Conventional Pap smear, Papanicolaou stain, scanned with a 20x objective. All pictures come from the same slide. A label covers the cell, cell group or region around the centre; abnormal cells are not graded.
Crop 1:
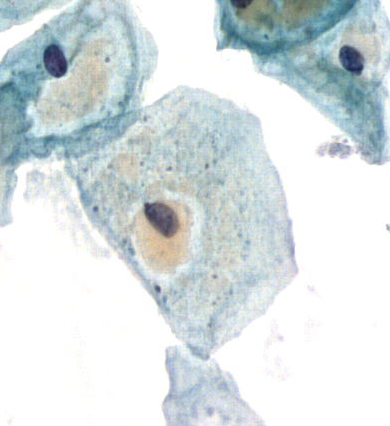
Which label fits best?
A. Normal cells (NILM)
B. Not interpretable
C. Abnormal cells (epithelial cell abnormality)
A. Normal cells (NILM)
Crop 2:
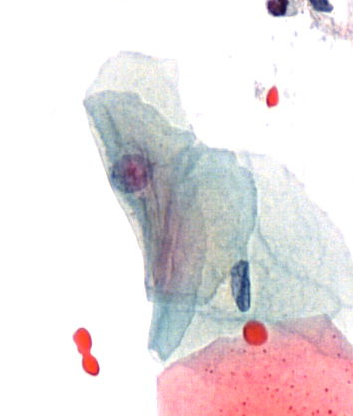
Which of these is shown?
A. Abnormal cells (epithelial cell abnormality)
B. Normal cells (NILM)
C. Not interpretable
B. Normal cells (NILM)
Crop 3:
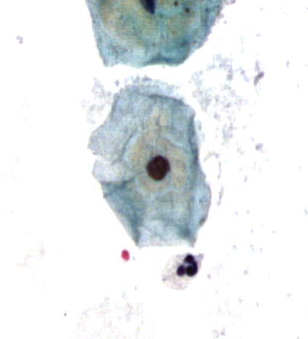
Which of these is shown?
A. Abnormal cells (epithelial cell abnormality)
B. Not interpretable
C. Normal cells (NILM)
C. Normal cells (NILM)